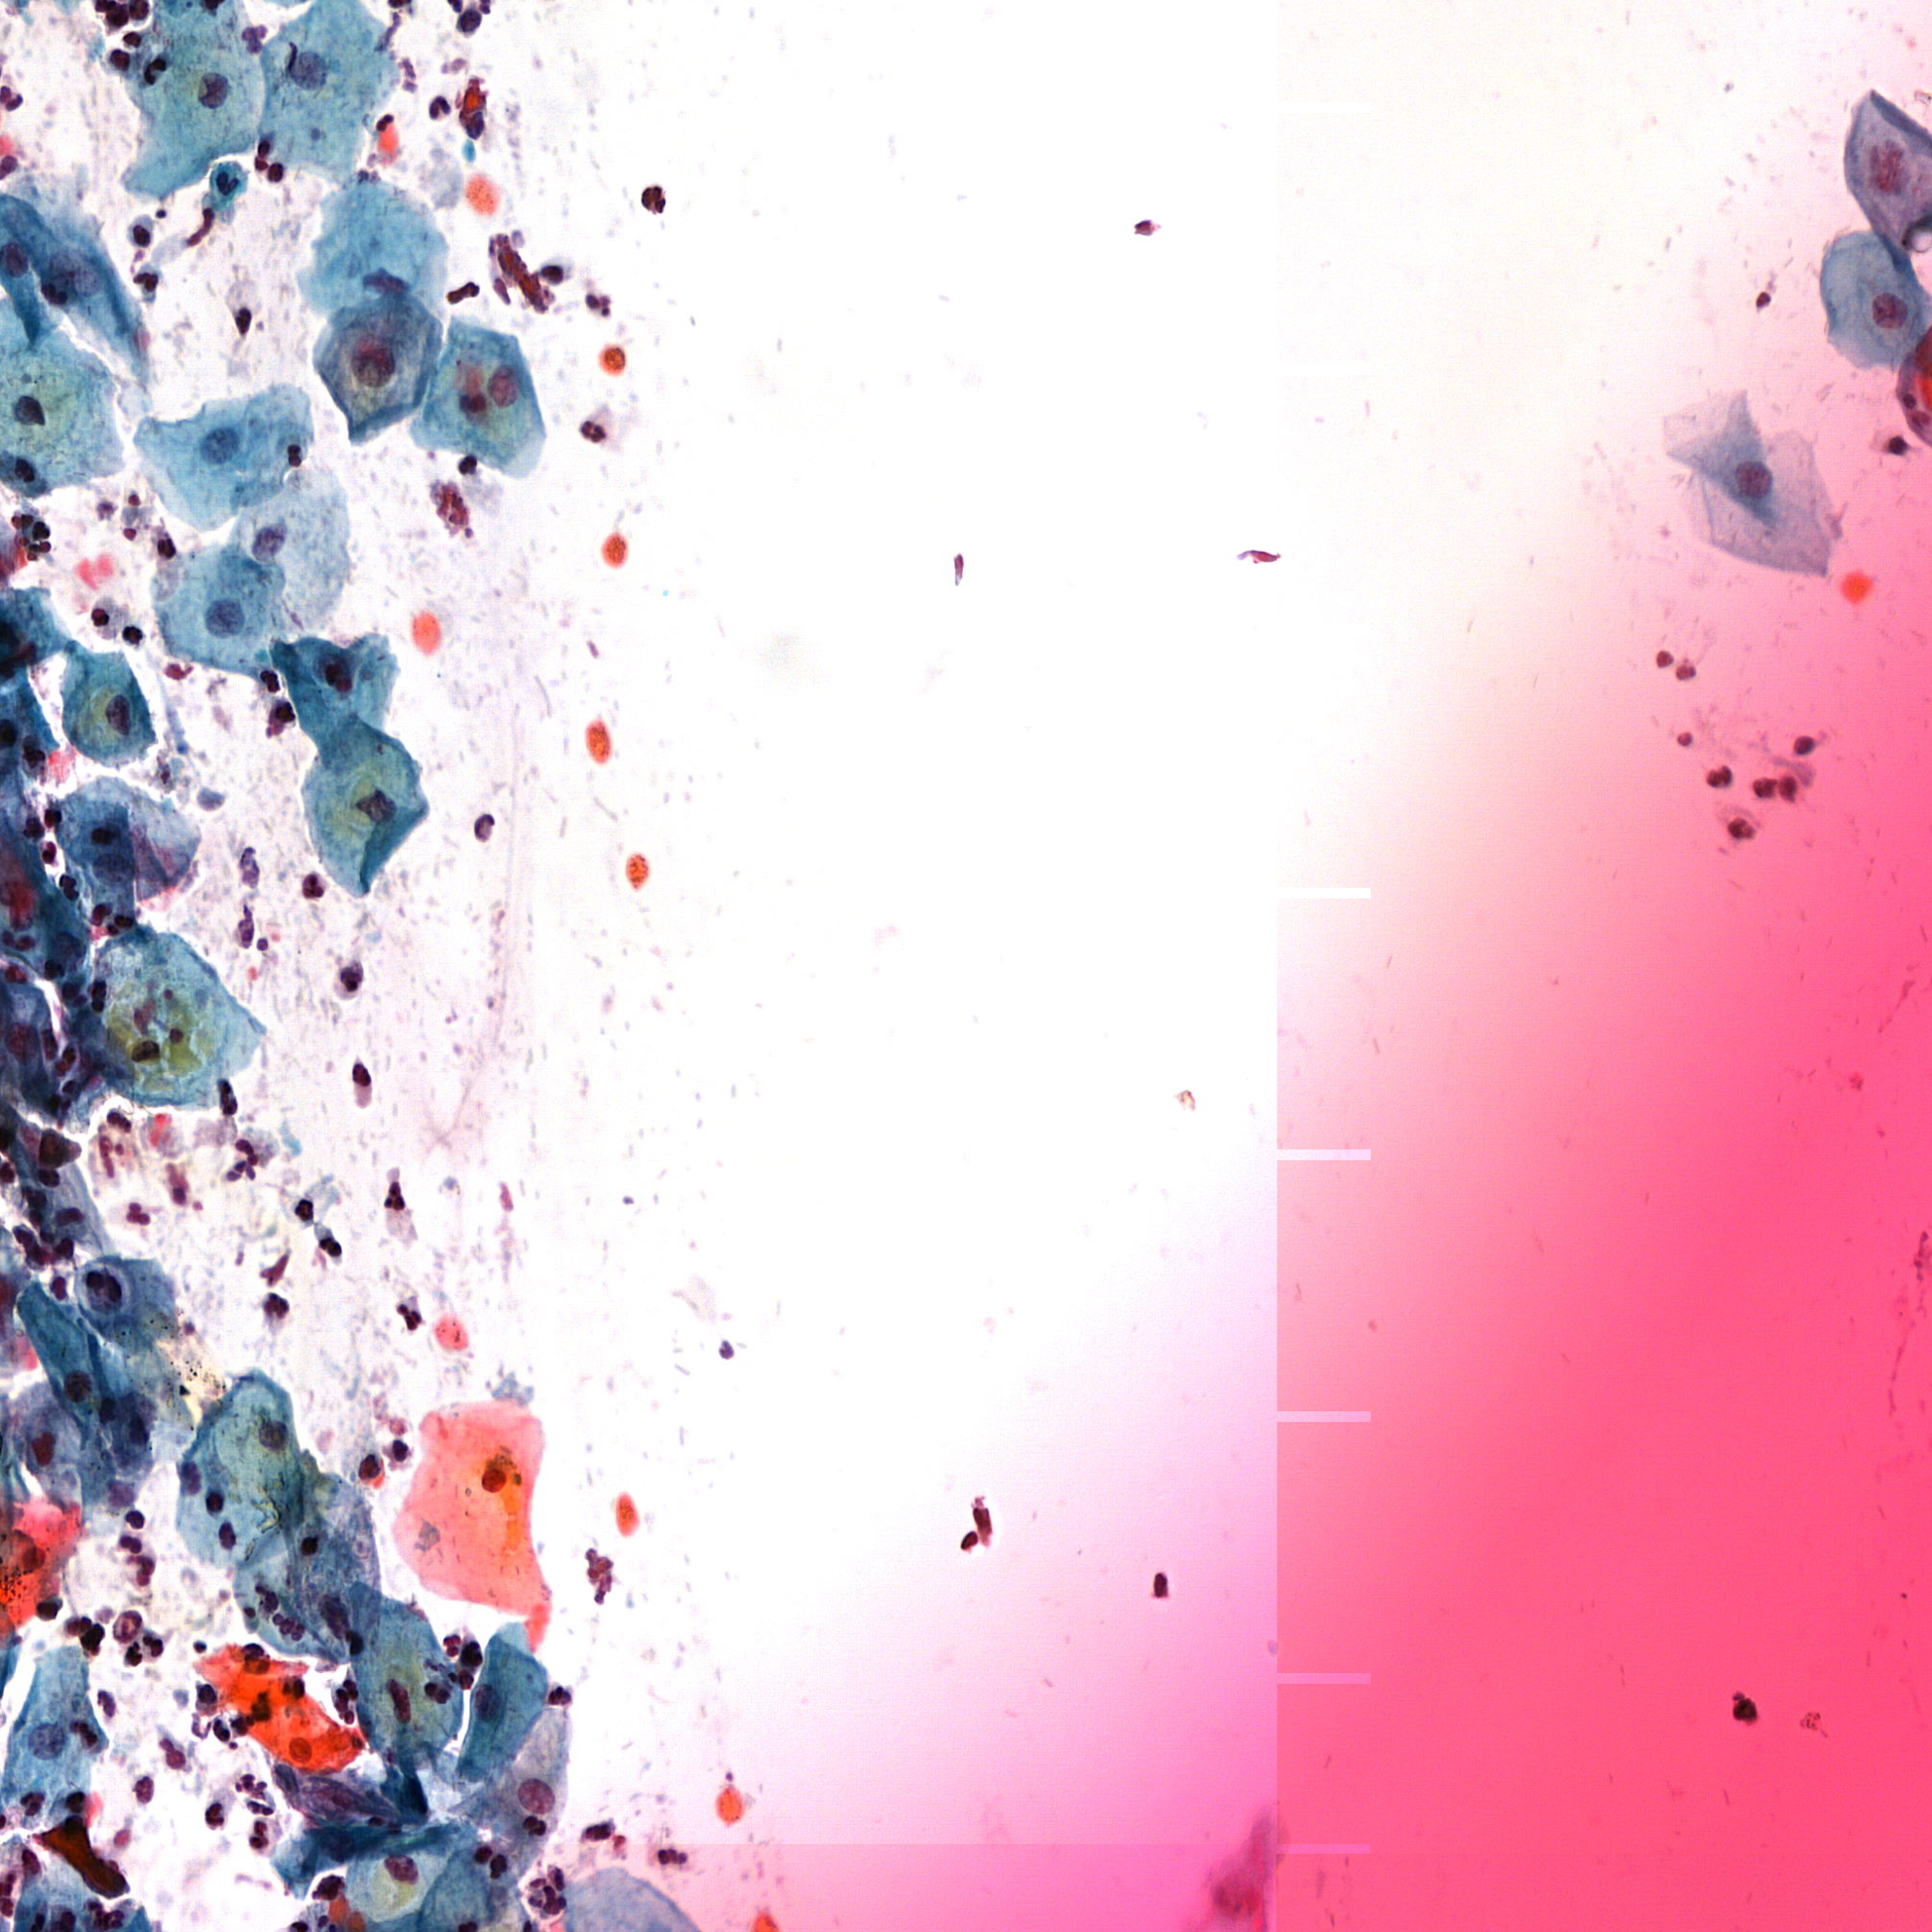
Papanicolaou-stained cervical smear.
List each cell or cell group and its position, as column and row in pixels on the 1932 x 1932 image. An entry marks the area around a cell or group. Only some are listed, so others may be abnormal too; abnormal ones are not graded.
1. Normal cells (NILM): column 261, row 120
2. Abnormal cells (epithelial cell abnormality): column 427, row 326
3. Normal cells (NILM): column 63, row 340
4. Normal cells (NILM): column 79, row 707